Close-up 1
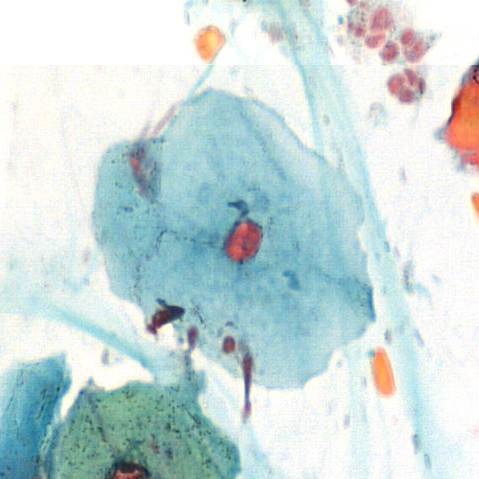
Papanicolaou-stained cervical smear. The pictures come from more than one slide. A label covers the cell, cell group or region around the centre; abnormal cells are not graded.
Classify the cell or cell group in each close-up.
Read as negative for intraepithelial lesion or malignancy (NILM).
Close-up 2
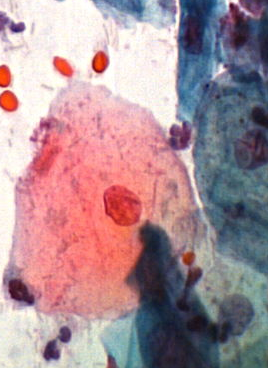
Read as abnormal cells (epithelial cell abnormality).
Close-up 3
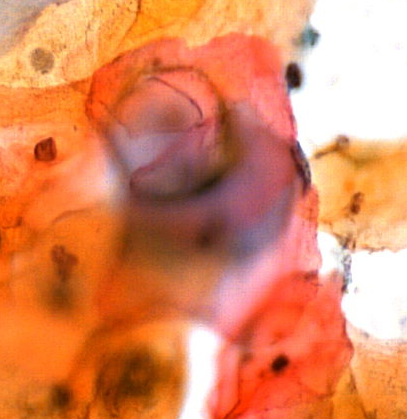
Seen here: negative for intraepithelial lesion or malignancy (NILM).
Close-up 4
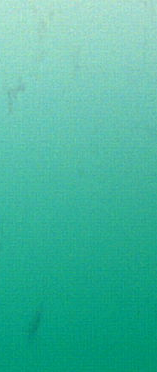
Classified as unsuitable for assessment.
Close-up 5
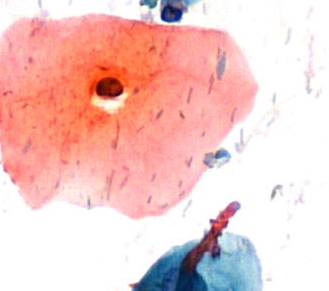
Classified as negative for intraepithelial lesion or malignancy (NILM).
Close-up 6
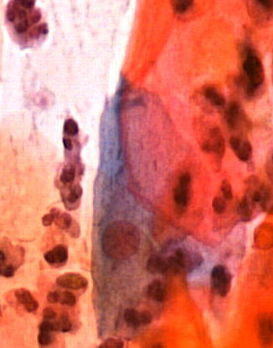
Negative for intraepithelial lesion or malignancy (NILM).